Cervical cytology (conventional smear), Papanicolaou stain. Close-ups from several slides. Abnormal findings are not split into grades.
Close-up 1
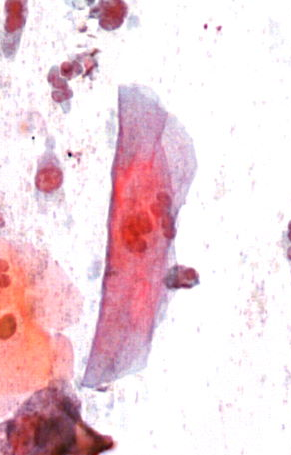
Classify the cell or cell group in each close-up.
Classified as unsuitable for assessment.
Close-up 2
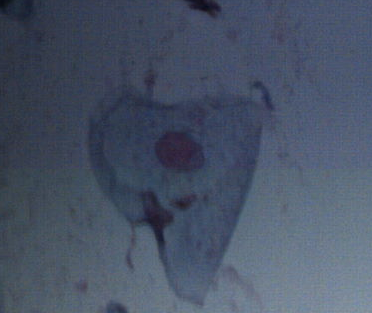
Unsuitable for assessment.
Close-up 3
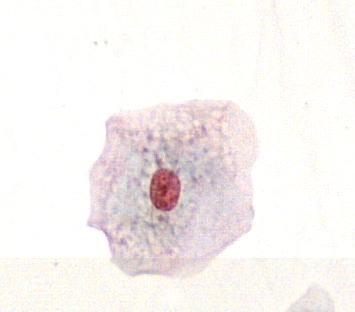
Classified as negative for intraepithelial lesion or malignancy (NILM).
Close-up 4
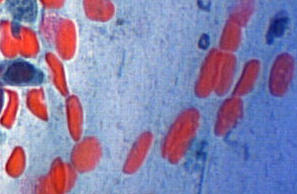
Seen here: unsuitable for assessment.
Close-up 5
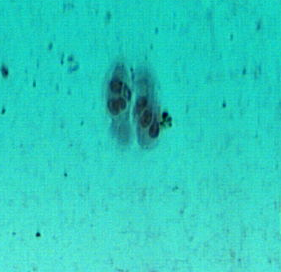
Classified as unsuitable for assessment.
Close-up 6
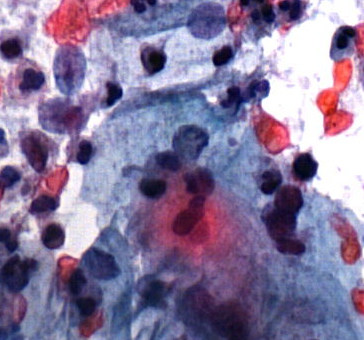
Interpretation: negative for intraepithelial lesion or malignancy (NILM).